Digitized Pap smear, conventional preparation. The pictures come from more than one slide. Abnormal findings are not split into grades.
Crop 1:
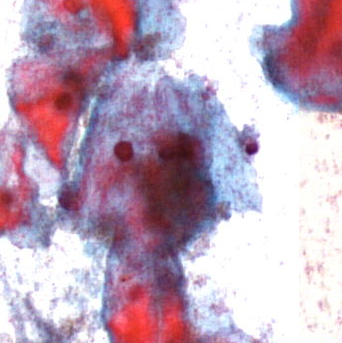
Read as normal cells (NILM).
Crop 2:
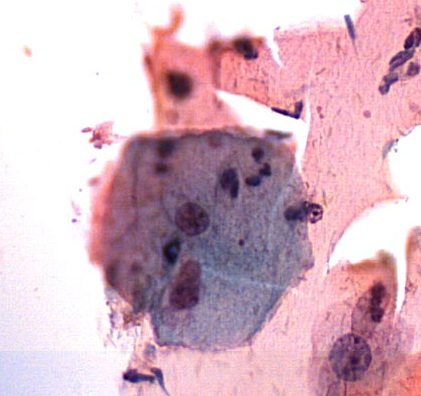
Seen here: normal cells (NILM).